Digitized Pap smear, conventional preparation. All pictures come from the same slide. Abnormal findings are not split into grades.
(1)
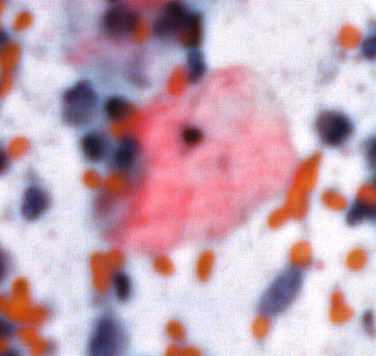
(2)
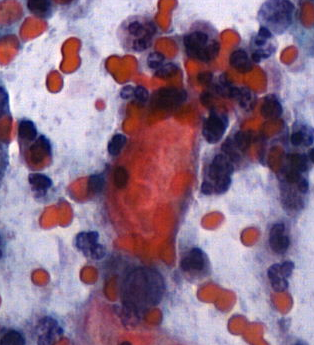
Image 1: not suitable for evaluation
Image 2: not suitable for evaluation